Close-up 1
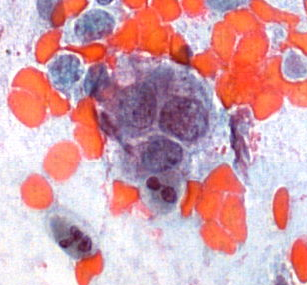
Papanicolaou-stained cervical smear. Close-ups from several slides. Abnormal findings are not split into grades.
Interpretation: abnormal epithelial cells.
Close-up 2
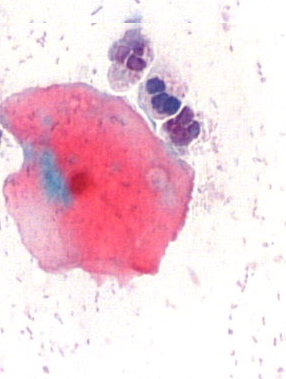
Read as no epithelial abnormality (NILM).
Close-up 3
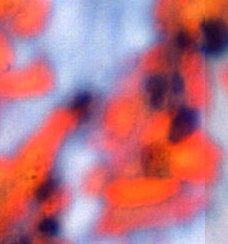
Abnormal epithelial cells.
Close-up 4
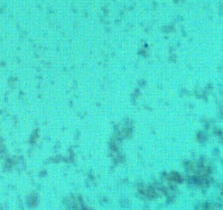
Read as not suitable for evaluation.